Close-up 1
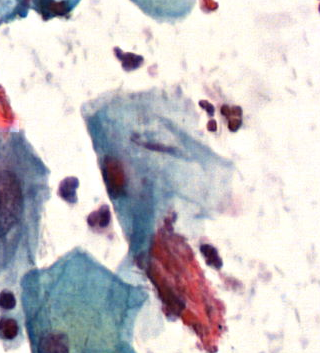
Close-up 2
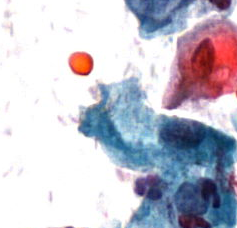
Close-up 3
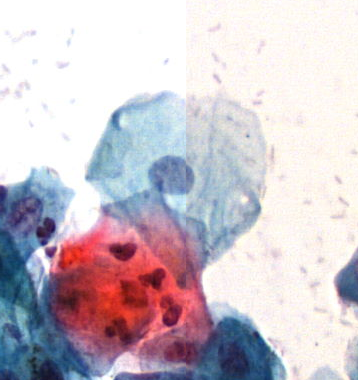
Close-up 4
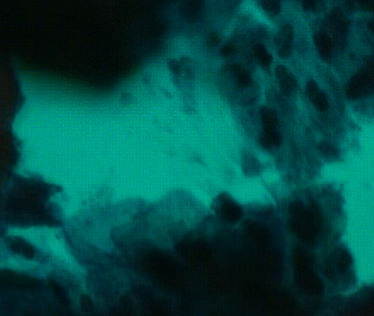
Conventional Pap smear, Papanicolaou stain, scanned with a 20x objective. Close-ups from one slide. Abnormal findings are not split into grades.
Close-up 1: normal, NILM
Close-up 2: abnormal epithelial cells
Close-up 3: normal, NILM
Close-up 4: unsuitable for assessment